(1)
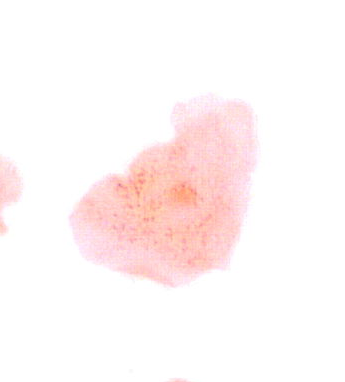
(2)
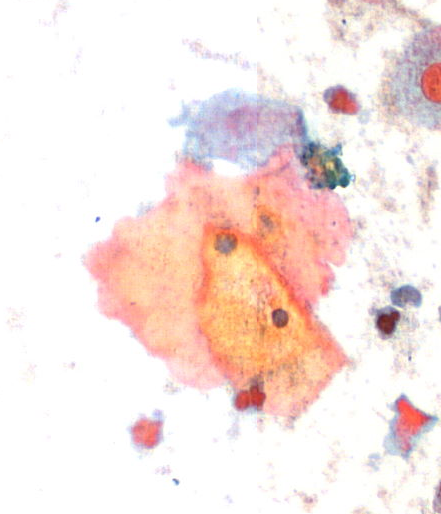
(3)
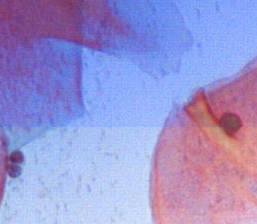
Digitized Pap smear, conventional preparation.
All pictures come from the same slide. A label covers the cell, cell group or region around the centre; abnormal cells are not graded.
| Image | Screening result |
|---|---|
| 1 | not suitable for evaluation |
| 2 | normal, NILM |
| 3 | not suitable for evaluation |